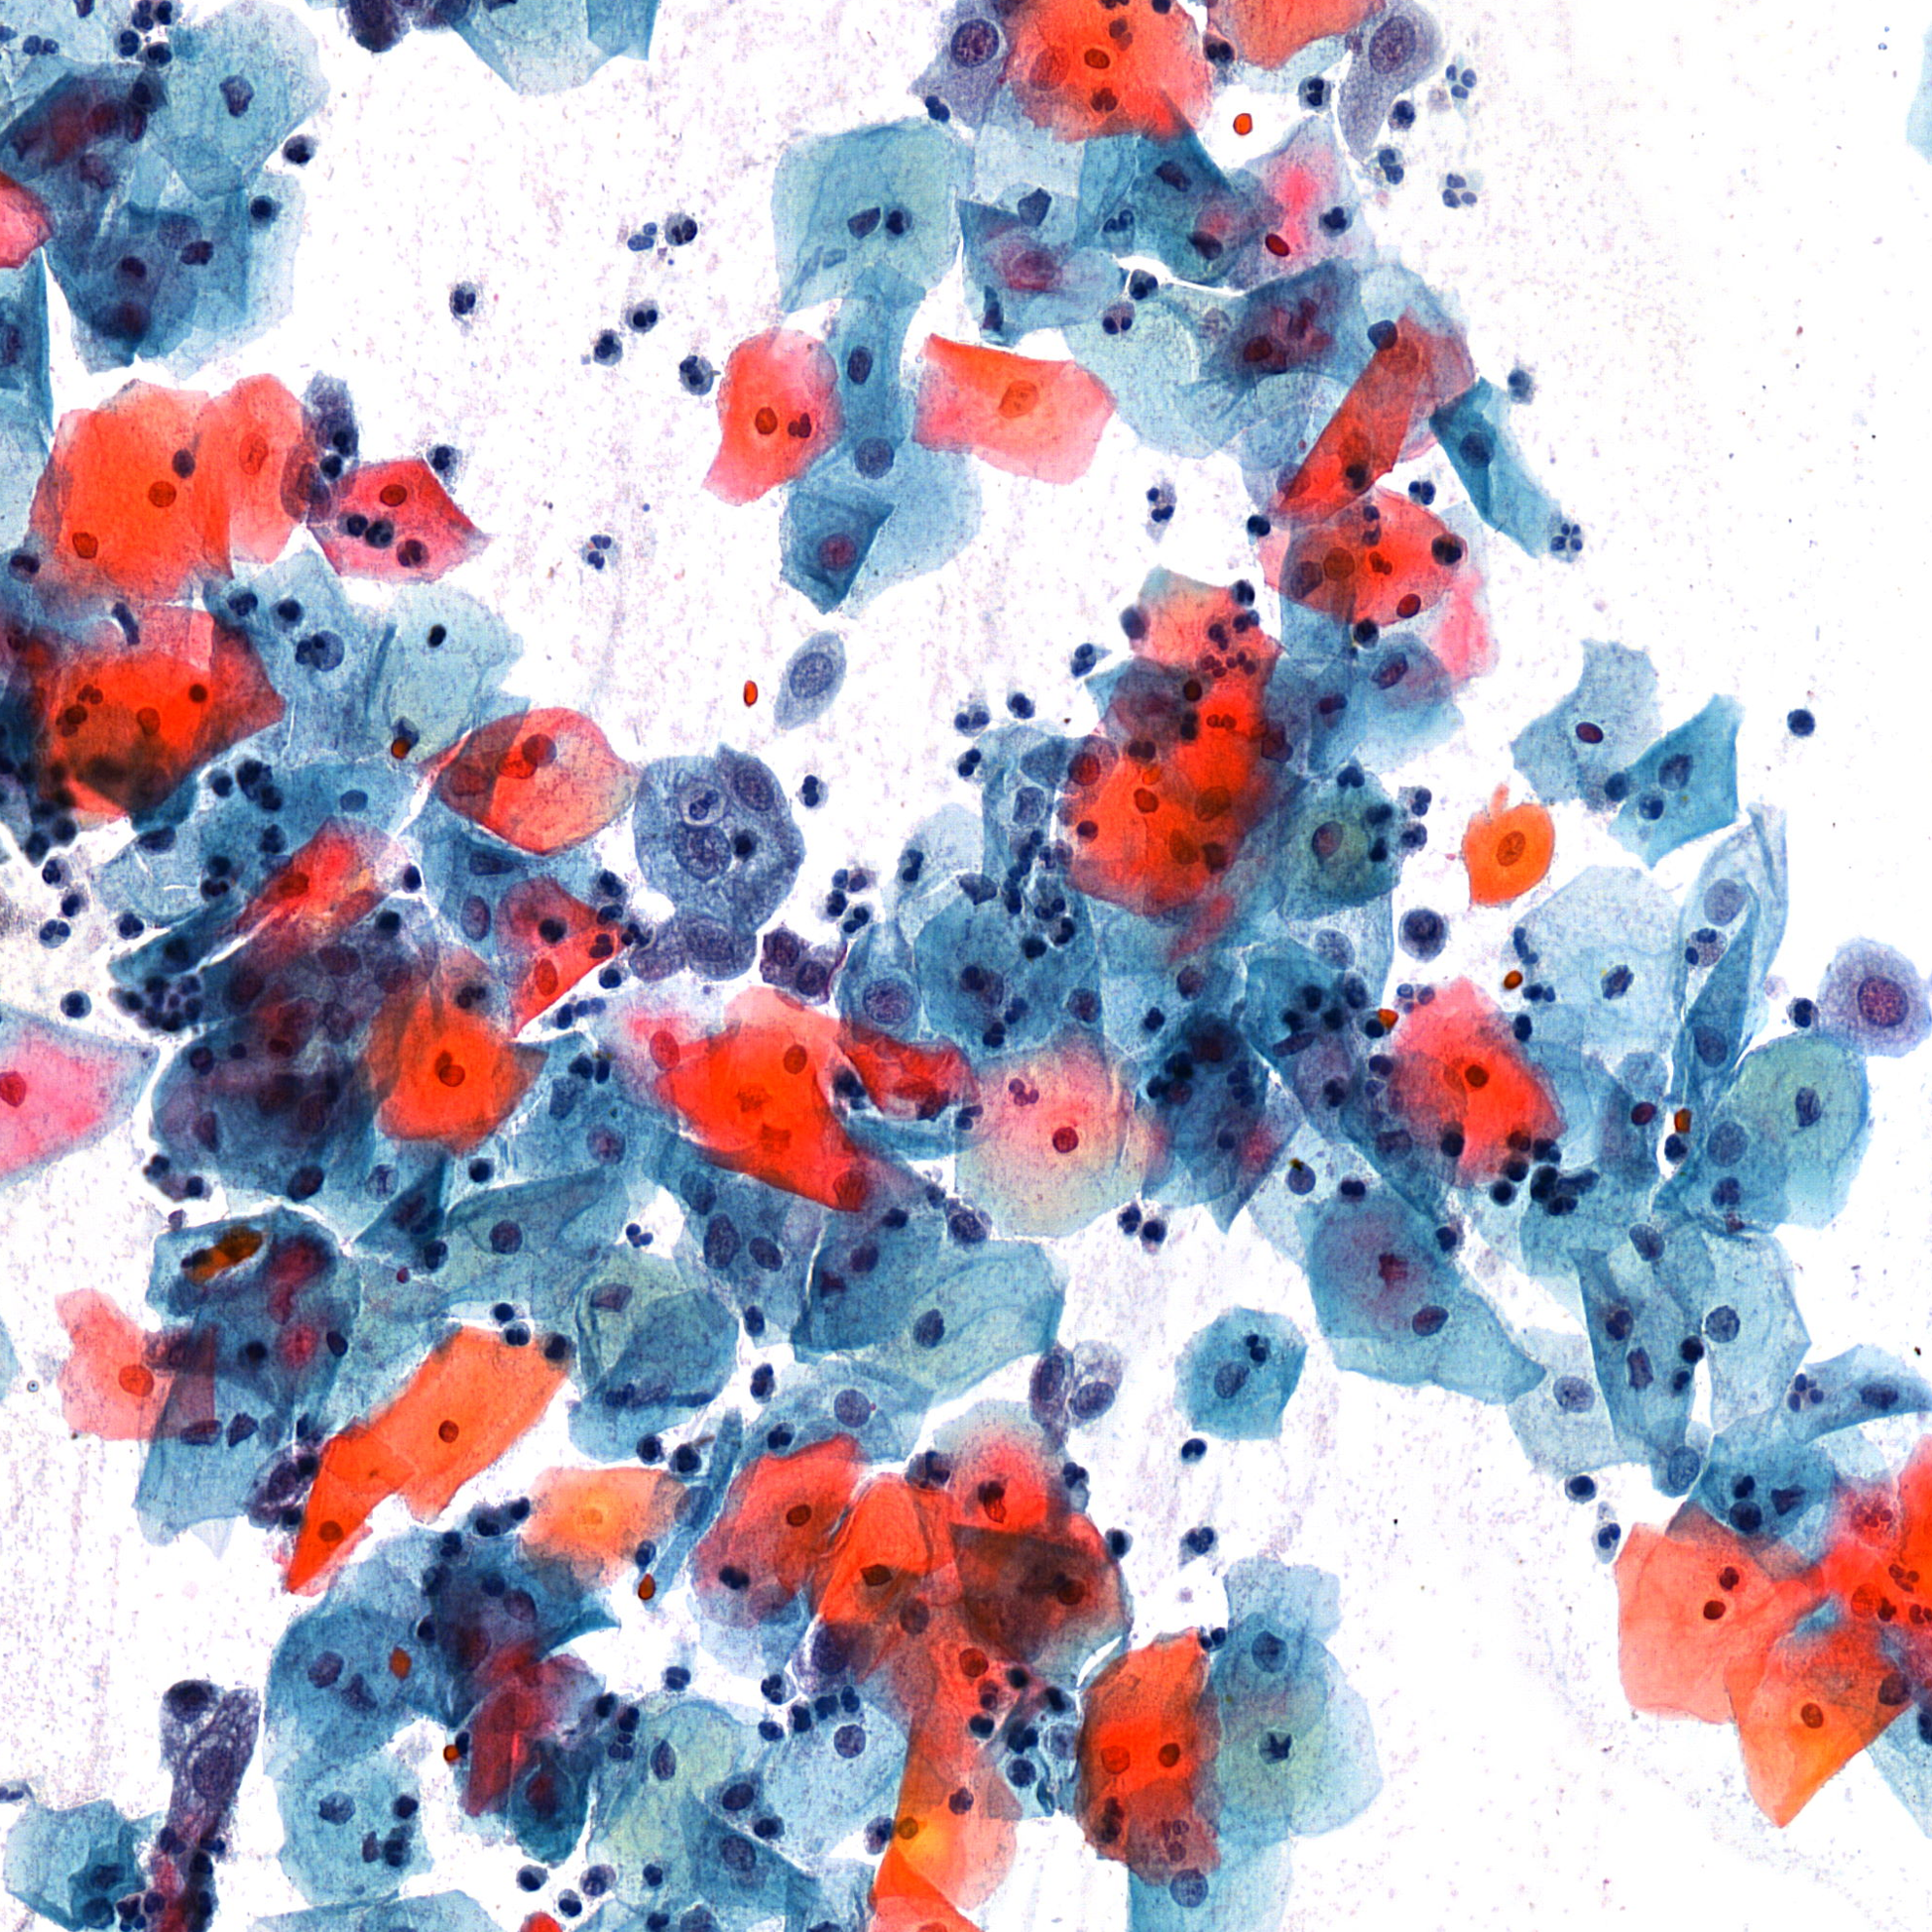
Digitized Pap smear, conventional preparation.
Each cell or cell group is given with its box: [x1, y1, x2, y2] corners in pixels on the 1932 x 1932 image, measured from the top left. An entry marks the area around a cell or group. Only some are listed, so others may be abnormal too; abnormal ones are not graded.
- [543, 672, 892, 1028]: abnormal cells (epithelial cell abnormality)
- [507, 828, 714, 1045]: normal cells (NILM)